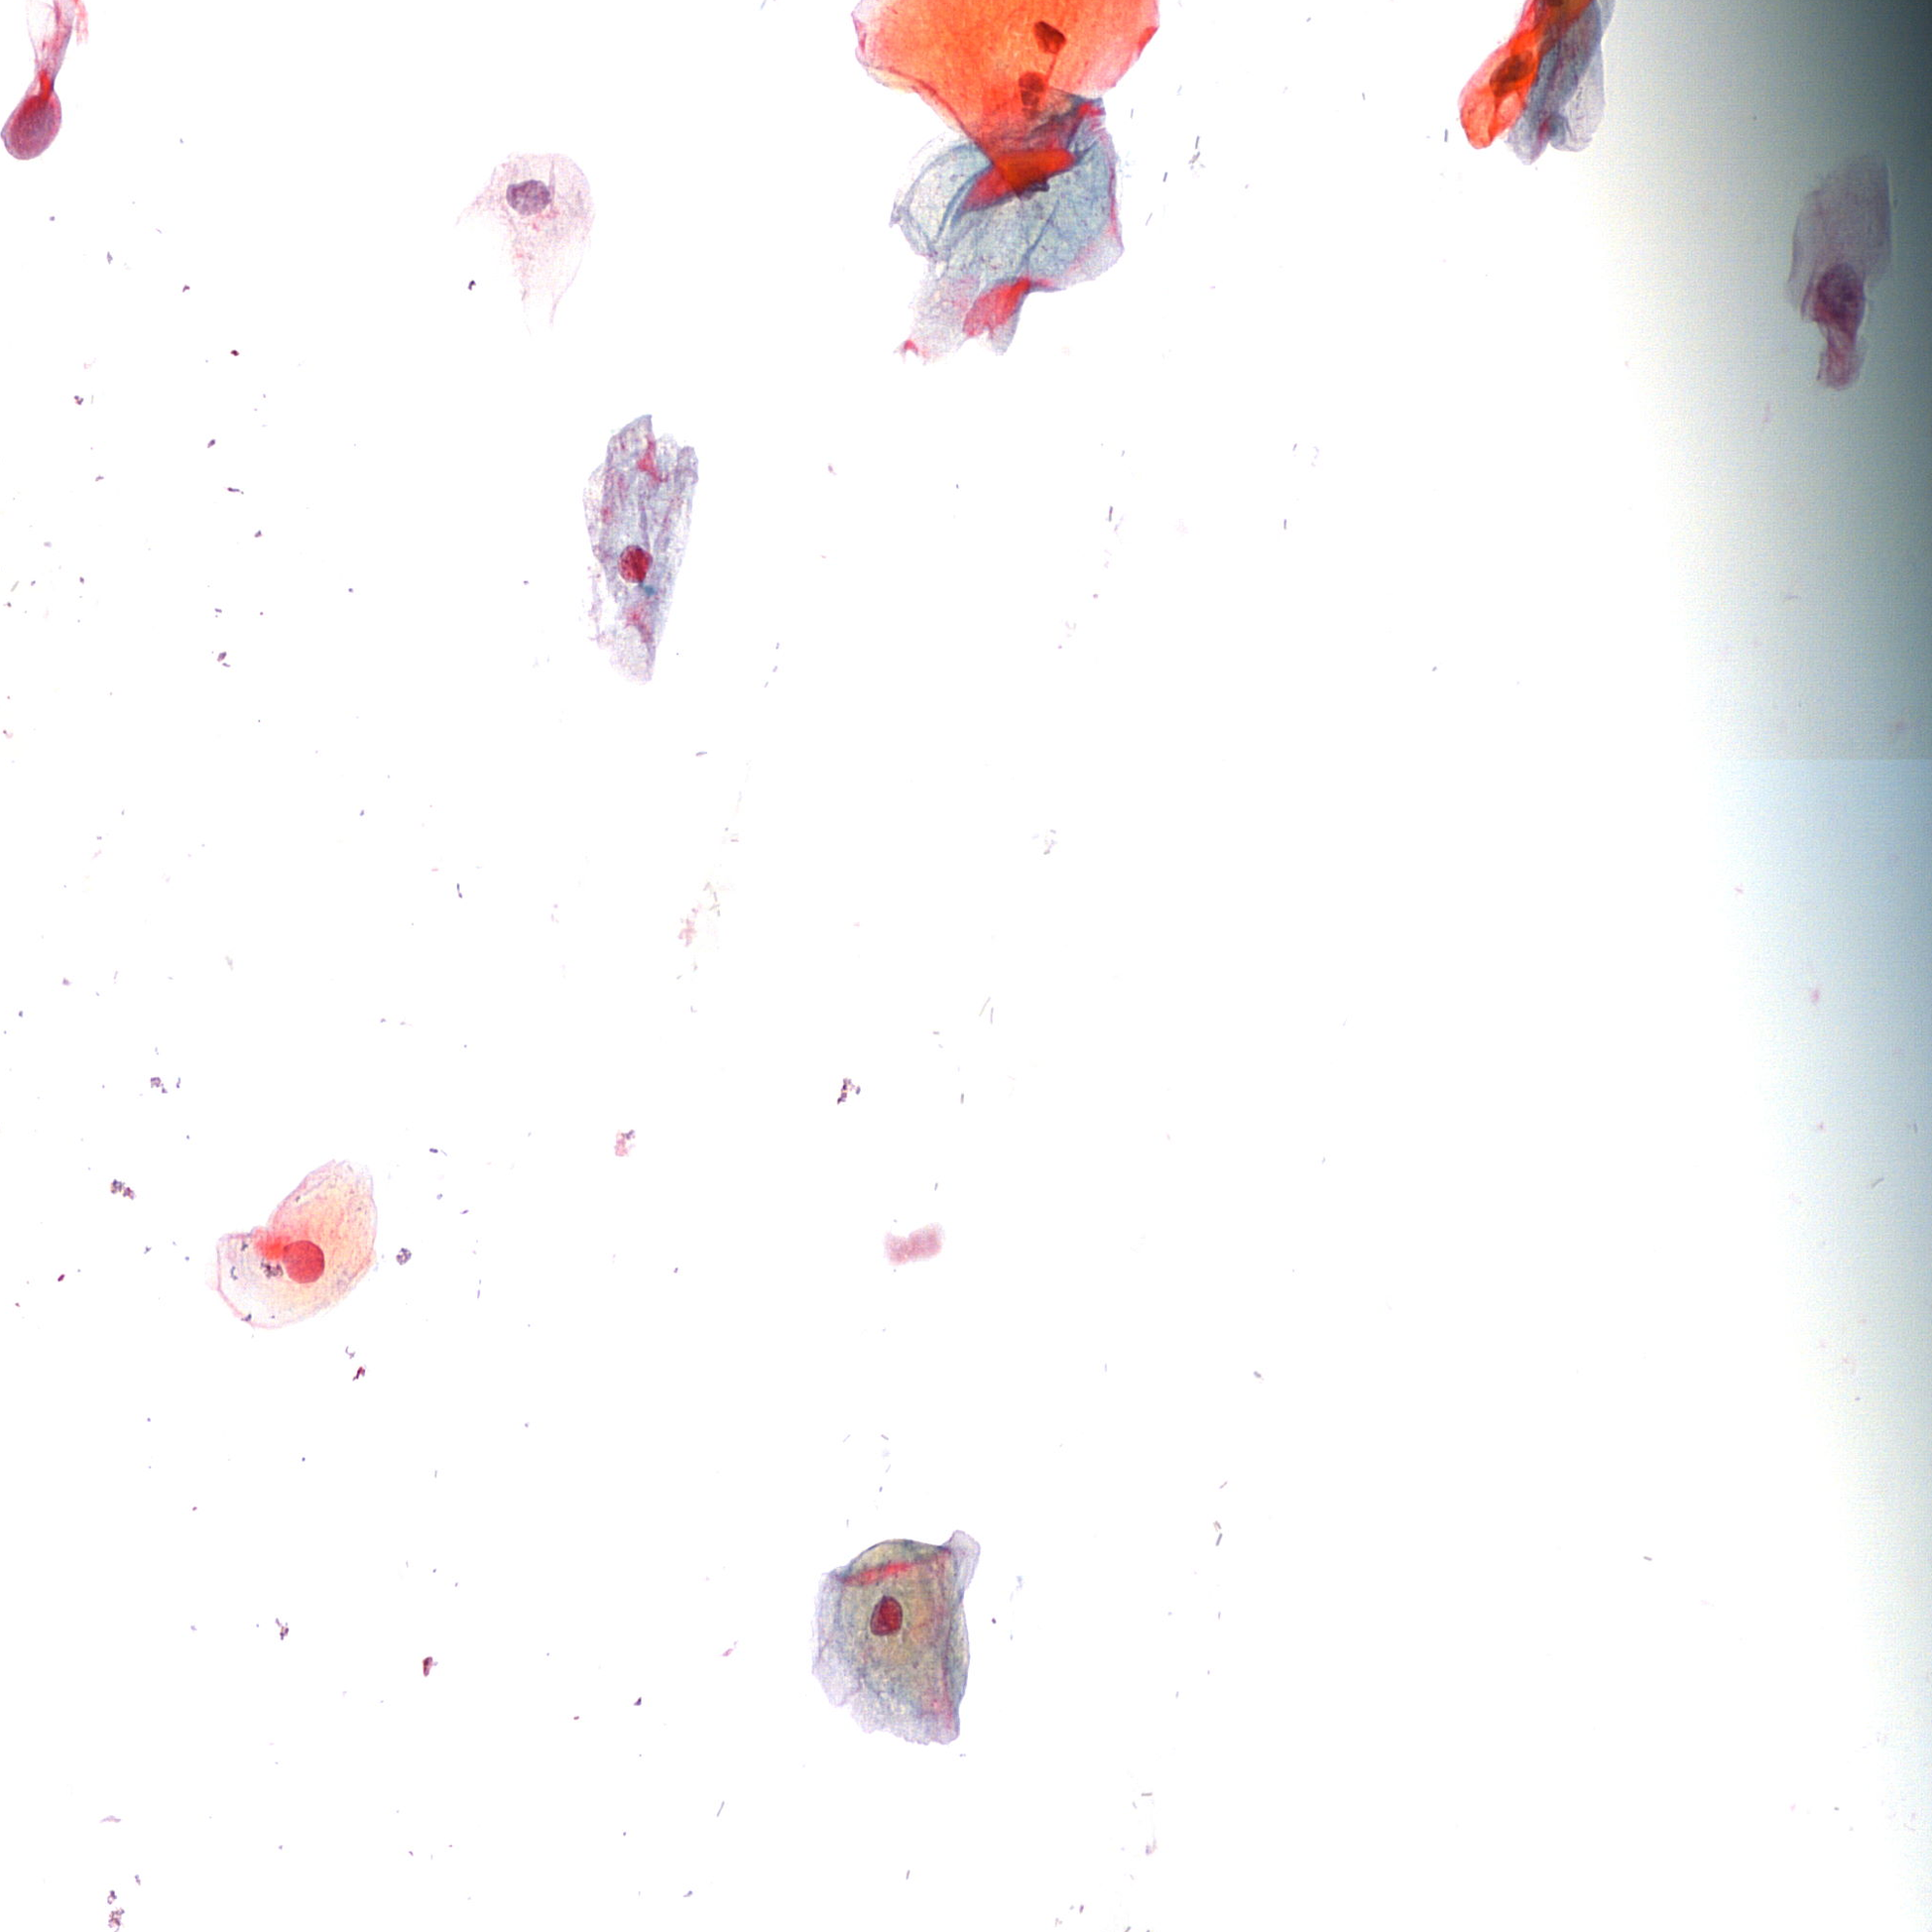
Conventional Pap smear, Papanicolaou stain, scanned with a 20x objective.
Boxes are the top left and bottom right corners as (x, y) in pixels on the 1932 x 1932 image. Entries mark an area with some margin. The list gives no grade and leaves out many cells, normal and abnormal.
Abnormal epithelial cells: (1478, 0), (1687, 116); (860, 118), (1177, 369); (142, 1076), (460, 1407)